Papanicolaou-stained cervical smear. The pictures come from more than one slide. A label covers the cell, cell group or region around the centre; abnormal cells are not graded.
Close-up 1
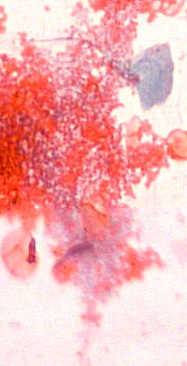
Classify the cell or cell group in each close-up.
Classified as unsuitable for assessment.
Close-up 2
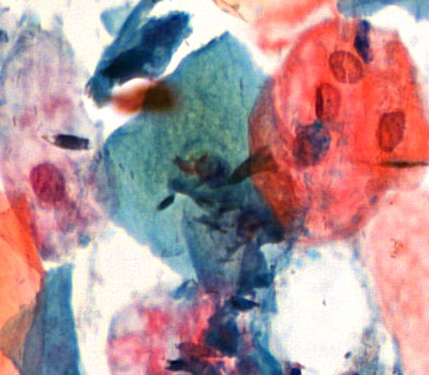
Classified as no epithelial abnormality (NILM).
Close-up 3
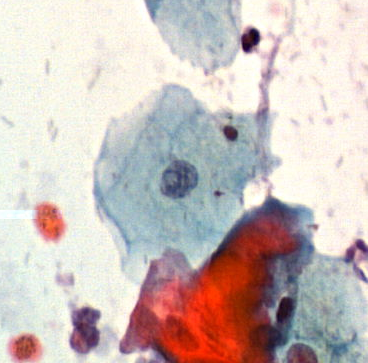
Interpretation: no epithelial abnormality (NILM).
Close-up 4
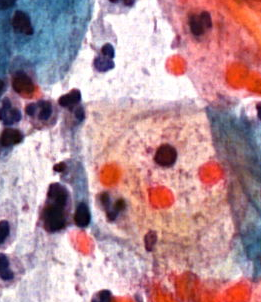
Interpretation: no epithelial abnormality (NILM).
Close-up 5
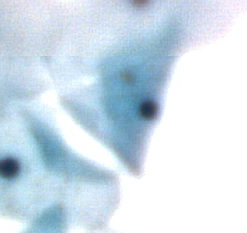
No epithelial abnormality (NILM).